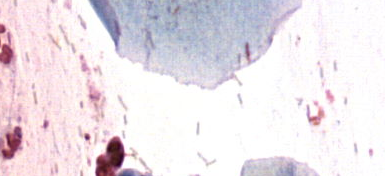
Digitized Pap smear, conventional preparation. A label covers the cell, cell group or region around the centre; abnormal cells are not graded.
Classified as unsuitable for assessment.